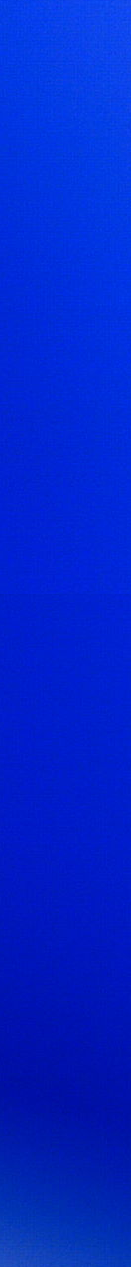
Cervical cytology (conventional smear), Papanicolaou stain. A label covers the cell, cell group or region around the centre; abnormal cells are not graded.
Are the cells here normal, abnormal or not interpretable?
Not interpretable.